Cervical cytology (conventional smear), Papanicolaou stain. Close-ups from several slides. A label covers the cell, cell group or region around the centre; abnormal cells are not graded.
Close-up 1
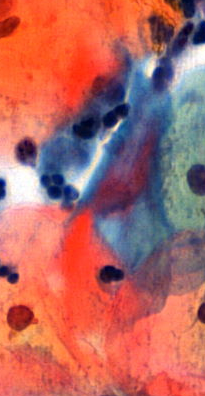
Interpretation: not suitable for evaluation.
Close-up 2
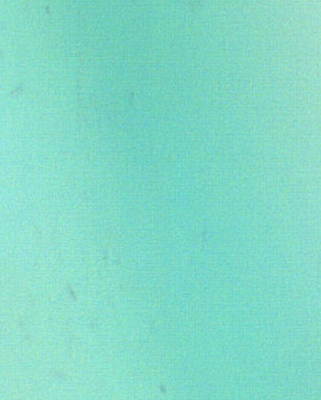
Seen here: not suitable for evaluation.